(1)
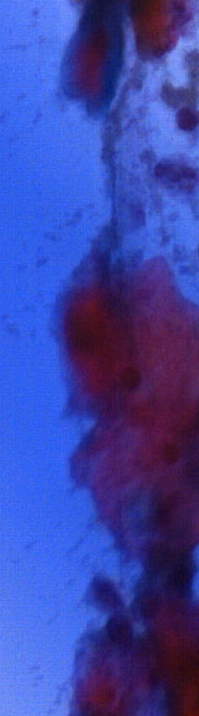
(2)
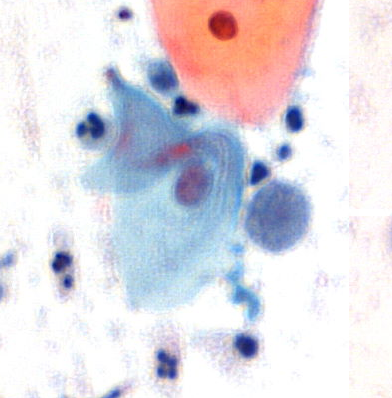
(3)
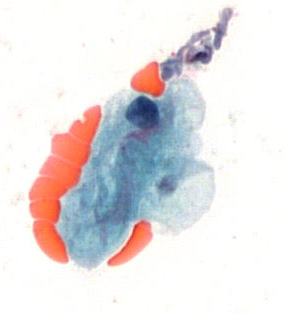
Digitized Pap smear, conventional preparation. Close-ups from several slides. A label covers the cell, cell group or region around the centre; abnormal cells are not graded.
Image 1: not interpretable
Image 2: not interpretable
Image 3: epithelial cell abnormality